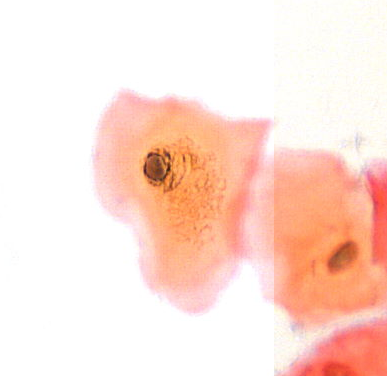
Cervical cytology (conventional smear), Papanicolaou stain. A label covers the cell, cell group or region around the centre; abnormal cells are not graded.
Screening result: negative for intraepithelial lesion or malignancy (NILM)